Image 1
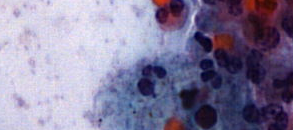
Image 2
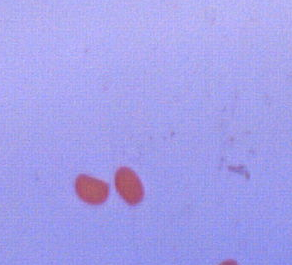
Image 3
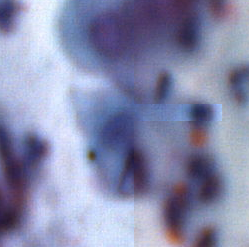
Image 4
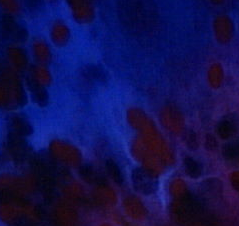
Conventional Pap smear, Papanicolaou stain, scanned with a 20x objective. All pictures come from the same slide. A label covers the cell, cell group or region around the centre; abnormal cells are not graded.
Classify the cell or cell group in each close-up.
Image 1: unsuitable for assessment
Image 2: unsuitable for assessment
Image 3: unsuitable for assessment
Image 4: unsuitable for assessment